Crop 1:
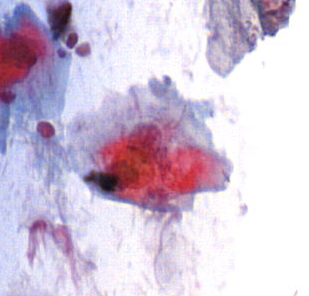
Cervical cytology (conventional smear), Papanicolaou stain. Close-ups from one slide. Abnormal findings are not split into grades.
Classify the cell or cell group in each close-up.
Negative for intraepithelial lesion or malignancy (NILM).
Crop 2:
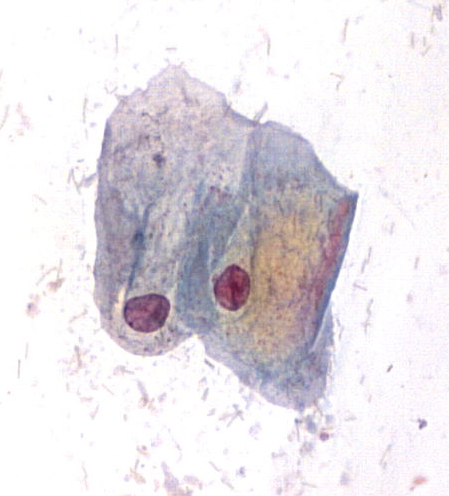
Read as negative for intraepithelial lesion or malignancy (NILM).
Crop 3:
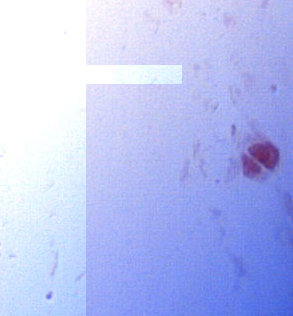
Interpretation: unsuitable for assessment.
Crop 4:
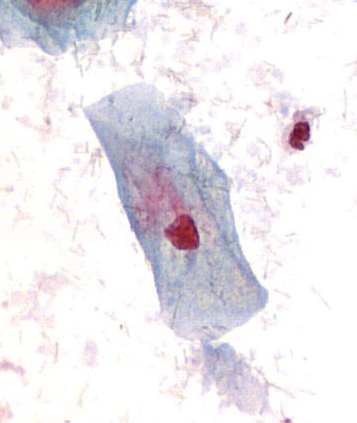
Classified as negative for intraepithelial lesion or malignancy (NILM).
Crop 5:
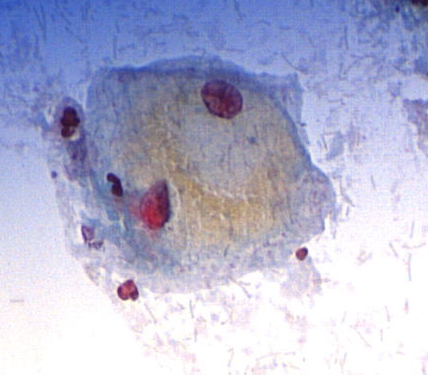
Classified as negative for intraepithelial lesion or malignancy (NILM).
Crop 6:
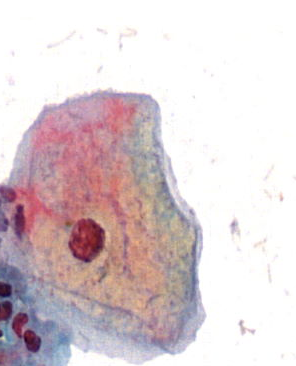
Interpretation: negative for intraepithelial lesion or malignancy (NILM).
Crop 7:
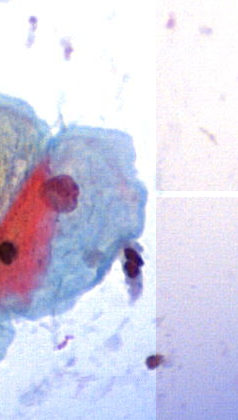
Read as negative for intraepithelial lesion or malignancy (NILM).
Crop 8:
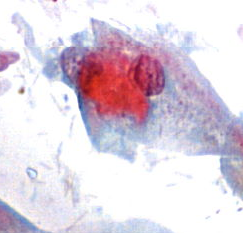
Classified as negative for intraepithelial lesion or malignancy (NILM).